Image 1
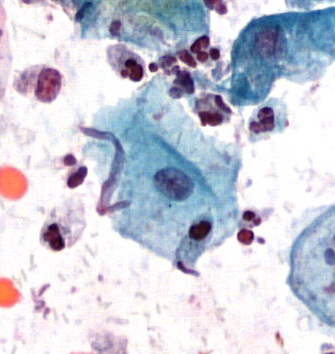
Digitized Pap smear, conventional preparation.
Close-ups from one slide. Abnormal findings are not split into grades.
Classified as normal cells (NILM).
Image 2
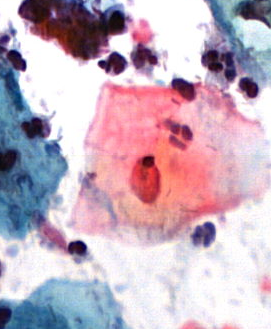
Normal cells (NILM).
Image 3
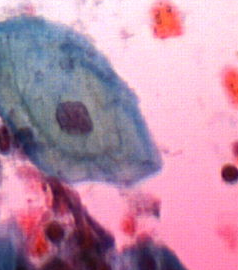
Interpretation: normal cells (NILM).
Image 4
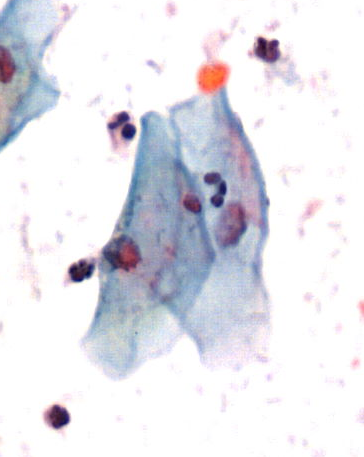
Classified as normal cells (NILM).
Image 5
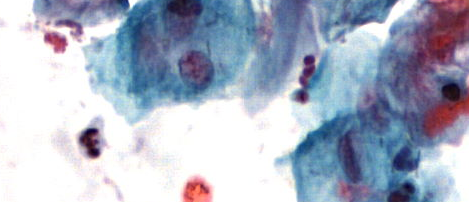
Normal cells (NILM).
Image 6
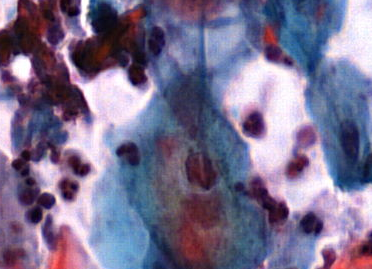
Classified as normal cells (NILM).
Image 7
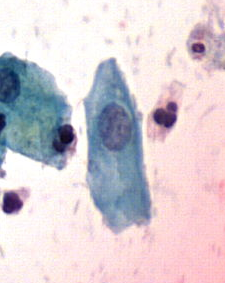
Normal cells (NILM).
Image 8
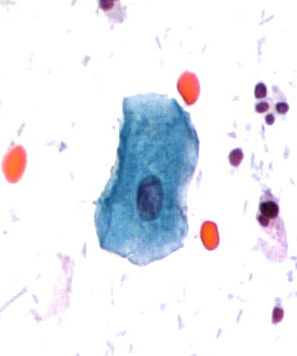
Seen here: abnormal epithelial cells.